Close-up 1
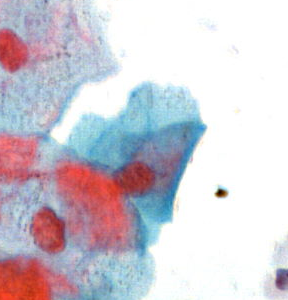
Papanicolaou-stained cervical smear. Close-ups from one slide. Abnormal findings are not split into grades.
Interpretation: negative for intraepithelial lesion or malignancy (NILM).
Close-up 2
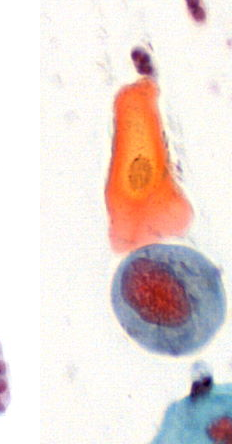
Epithelial cell abnormality.
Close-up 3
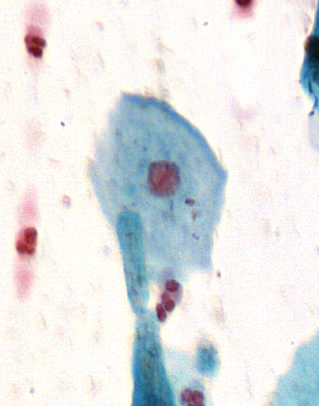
Seen here: negative for intraepithelial lesion or malignancy (NILM).
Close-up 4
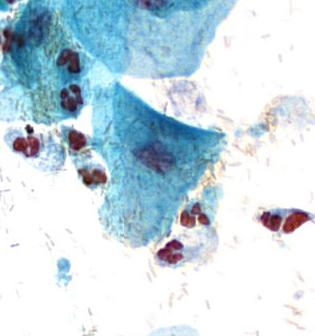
Negative for intraepithelial lesion or malignancy (NILM).
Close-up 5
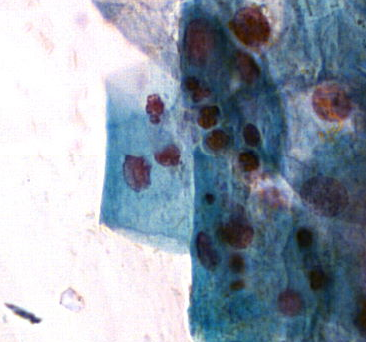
Classified as negative for intraepithelial lesion or malignancy (NILM).
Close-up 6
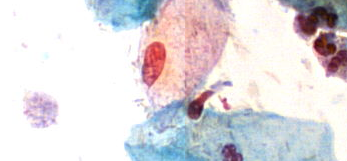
Classified as negative for intraepithelial lesion or malignancy (NILM).